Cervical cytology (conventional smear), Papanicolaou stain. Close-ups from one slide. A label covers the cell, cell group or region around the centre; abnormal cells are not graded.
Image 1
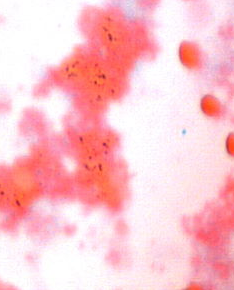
Seen here: not suitable for evaluation.
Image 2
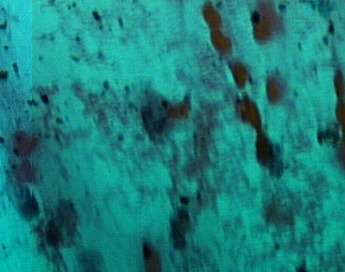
Interpretation: not suitable for evaluation.
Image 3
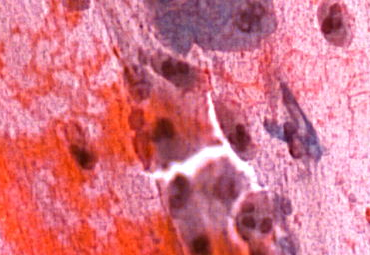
Classified as not suitable for evaluation.
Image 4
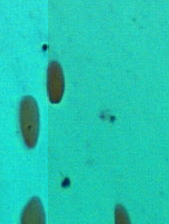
Read as not suitable for evaluation.